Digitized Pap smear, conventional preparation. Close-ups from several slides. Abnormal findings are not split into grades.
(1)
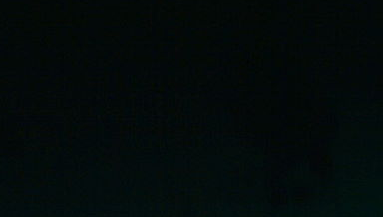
Read as not interpretable.
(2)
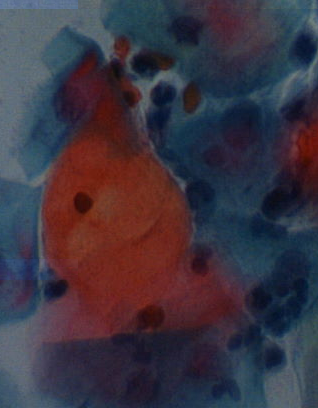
Negative for intraepithelial lesion or malignancy (NILM).
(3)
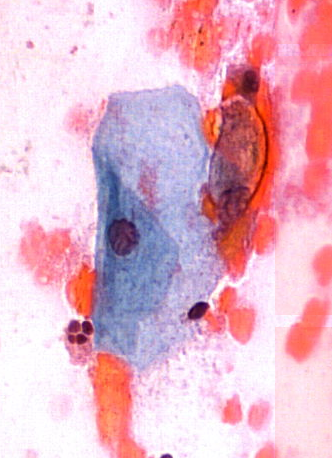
Negative for intraepithelial lesion or malignancy (NILM).
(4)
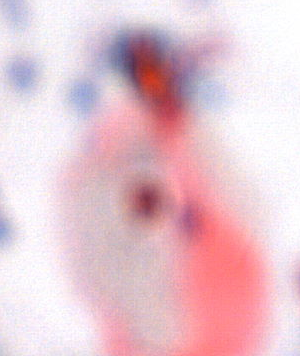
Read as not interpretable.
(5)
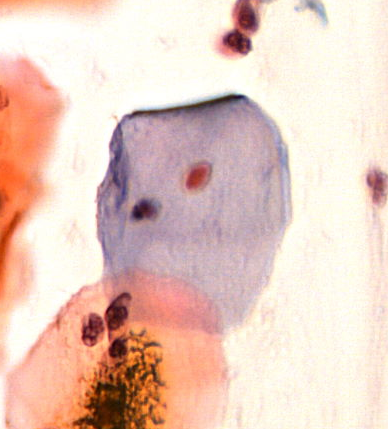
Negative for intraepithelial lesion or malignancy (NILM).
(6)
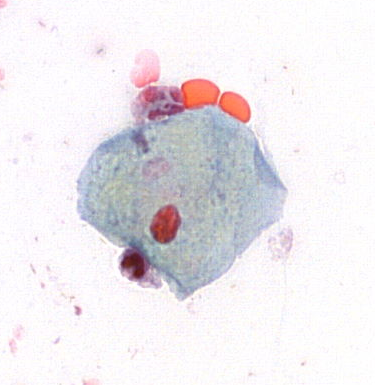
Classified as negative for intraepithelial lesion or malignancy (NILM).
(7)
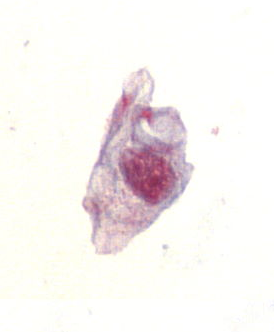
Read as epithelial cell abnormality.
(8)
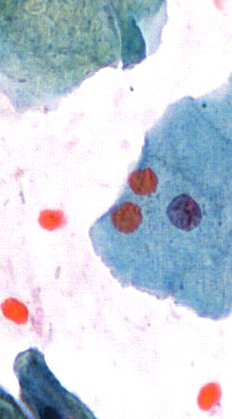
Seen here: negative for intraepithelial lesion or malignancy (NILM).